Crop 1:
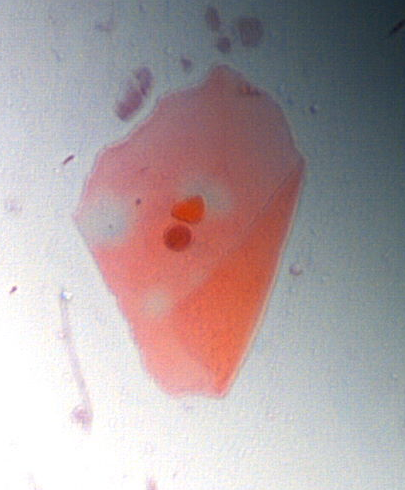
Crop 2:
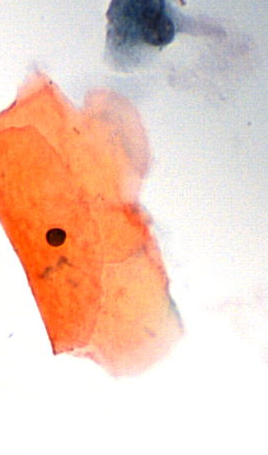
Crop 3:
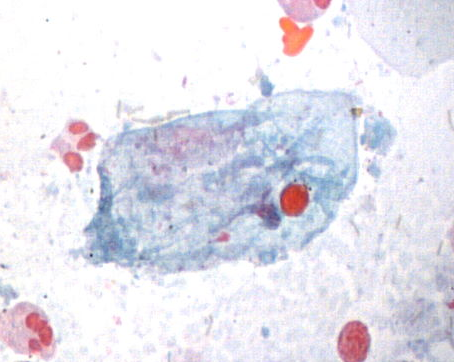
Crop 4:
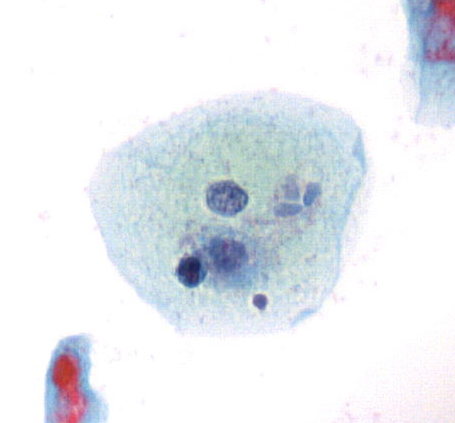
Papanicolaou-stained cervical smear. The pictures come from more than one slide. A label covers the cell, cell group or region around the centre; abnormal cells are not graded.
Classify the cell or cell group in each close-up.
Crop 1: normal cells (NILM)
Crop 2: normal cells (NILM)
Crop 3: normal cells (NILM)
Crop 4: normal cells (NILM)